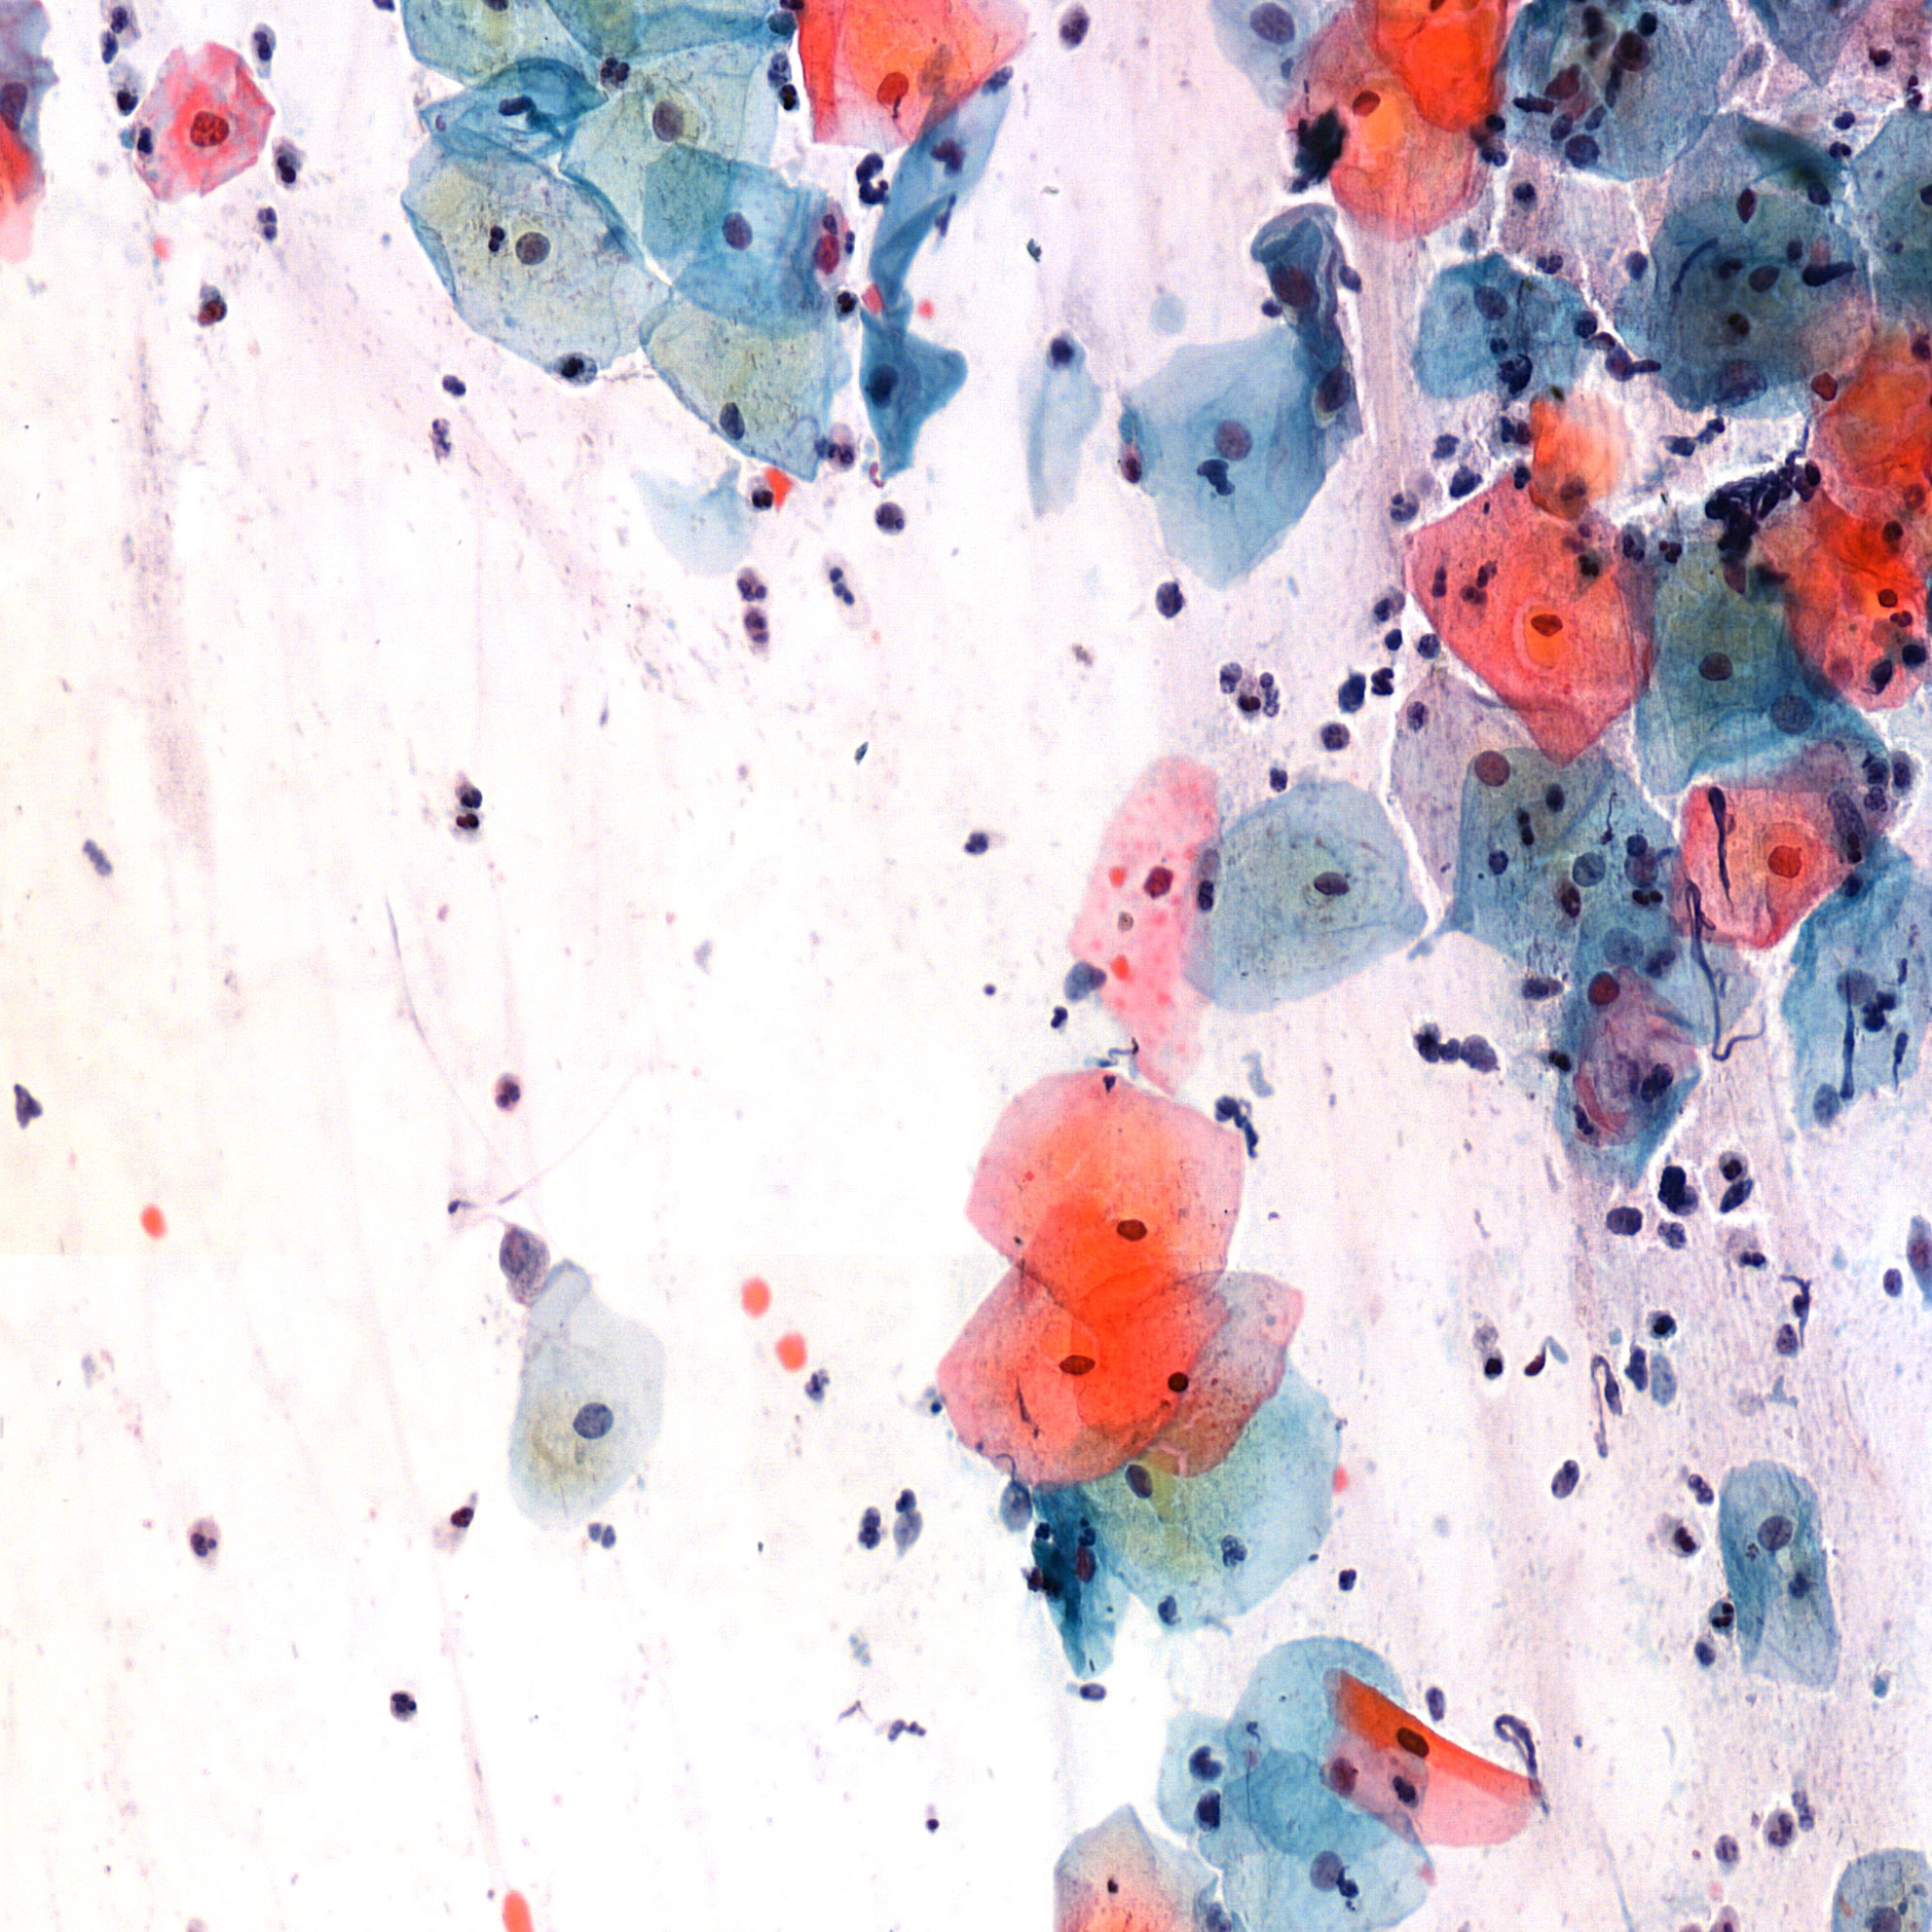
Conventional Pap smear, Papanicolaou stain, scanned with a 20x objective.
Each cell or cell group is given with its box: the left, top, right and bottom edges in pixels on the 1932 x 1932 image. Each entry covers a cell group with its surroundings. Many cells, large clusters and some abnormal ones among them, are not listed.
1. Negative for intraepithelial lesion or malignancy (NILM): left=1408, top=0, right=1832, bottom=254